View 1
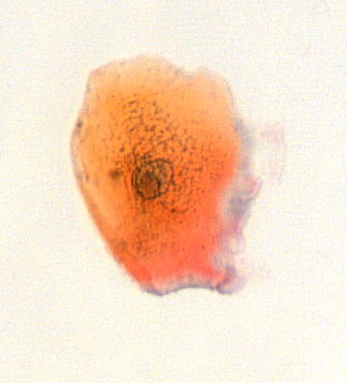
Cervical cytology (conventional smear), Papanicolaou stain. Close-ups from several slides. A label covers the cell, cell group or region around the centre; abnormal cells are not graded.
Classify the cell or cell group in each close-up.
Classified as normal cells (NILM).
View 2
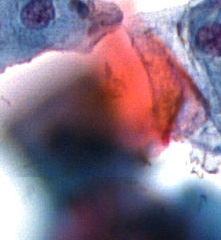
Not suitable for evaluation.
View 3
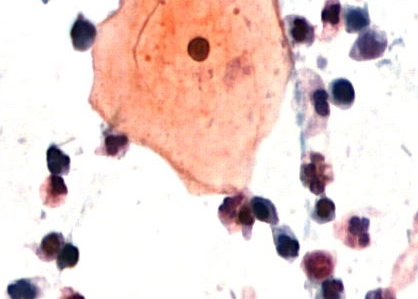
Seen here: normal cells (NILM).
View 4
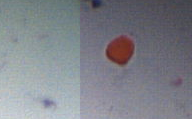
Classified as not suitable for evaluation.
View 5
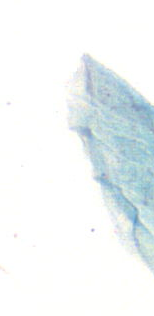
Classified as not suitable for evaluation.
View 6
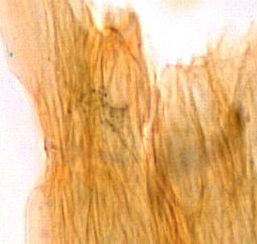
Seen here: not suitable for evaluation.